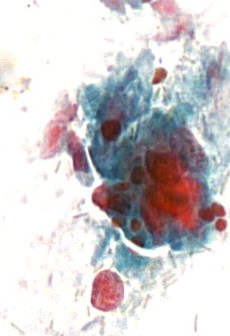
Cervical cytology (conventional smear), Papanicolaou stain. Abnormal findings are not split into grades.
Seen here: not suitable for evaluation.